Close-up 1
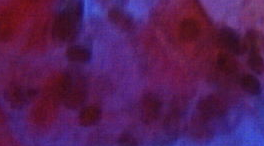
Conventional Pap smear, Papanicolaou stain, scanned with a 20x objective.
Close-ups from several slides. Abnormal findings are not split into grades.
Seen here: unsuitable for assessment.
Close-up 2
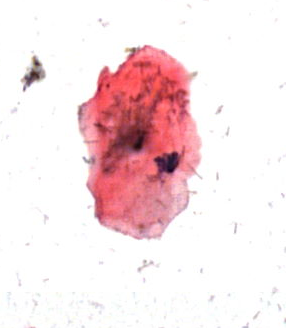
Unsuitable for assessment.
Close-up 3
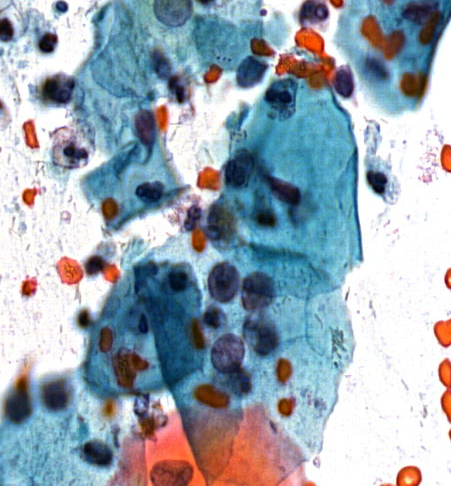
Seen here: normal, NILM.